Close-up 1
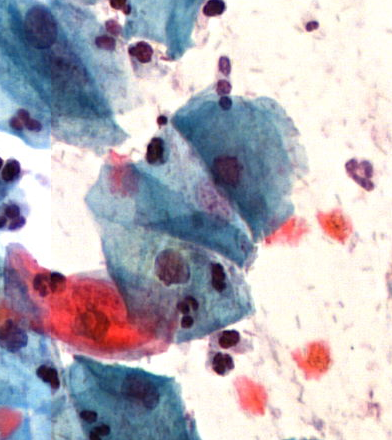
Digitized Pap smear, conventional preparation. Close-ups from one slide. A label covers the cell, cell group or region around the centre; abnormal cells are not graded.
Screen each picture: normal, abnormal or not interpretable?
Seen here: negative for intraepithelial lesion or malignancy (NILM).
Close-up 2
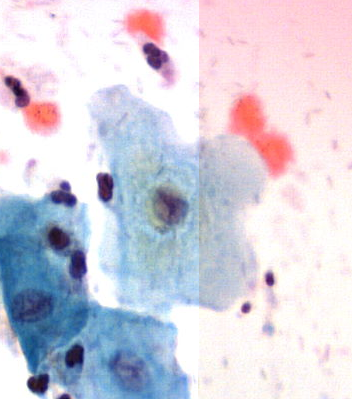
Interpretation: negative for intraepithelial lesion or malignancy (NILM).
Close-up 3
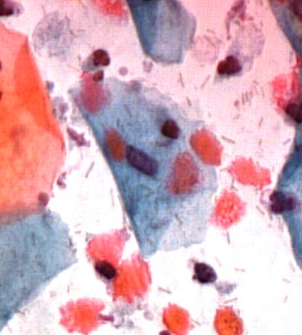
Classified as negative for intraepithelial lesion or malignancy (NILM).
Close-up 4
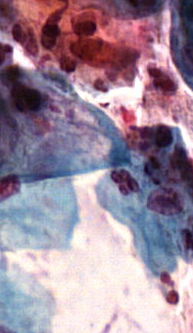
Classified as unsuitable for assessment.
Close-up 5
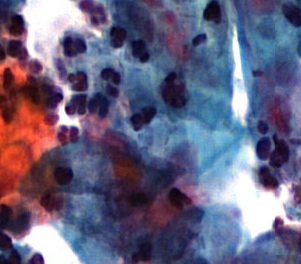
Read as negative for intraepithelial lesion or malignancy (NILM).
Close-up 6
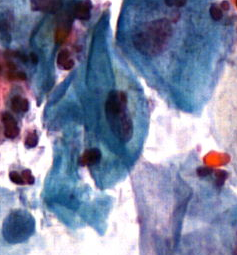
Classified as abnormal cells (epithelial cell abnormality).
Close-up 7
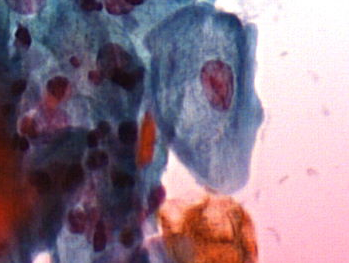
Read as negative for intraepithelial lesion or malignancy (NILM).
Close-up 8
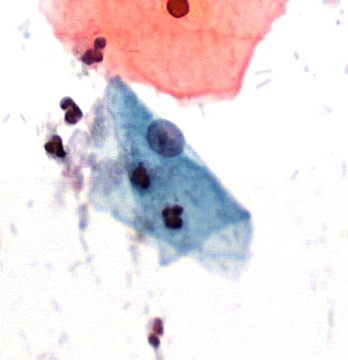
Classified as negative for intraepithelial lesion or malignancy (NILM).